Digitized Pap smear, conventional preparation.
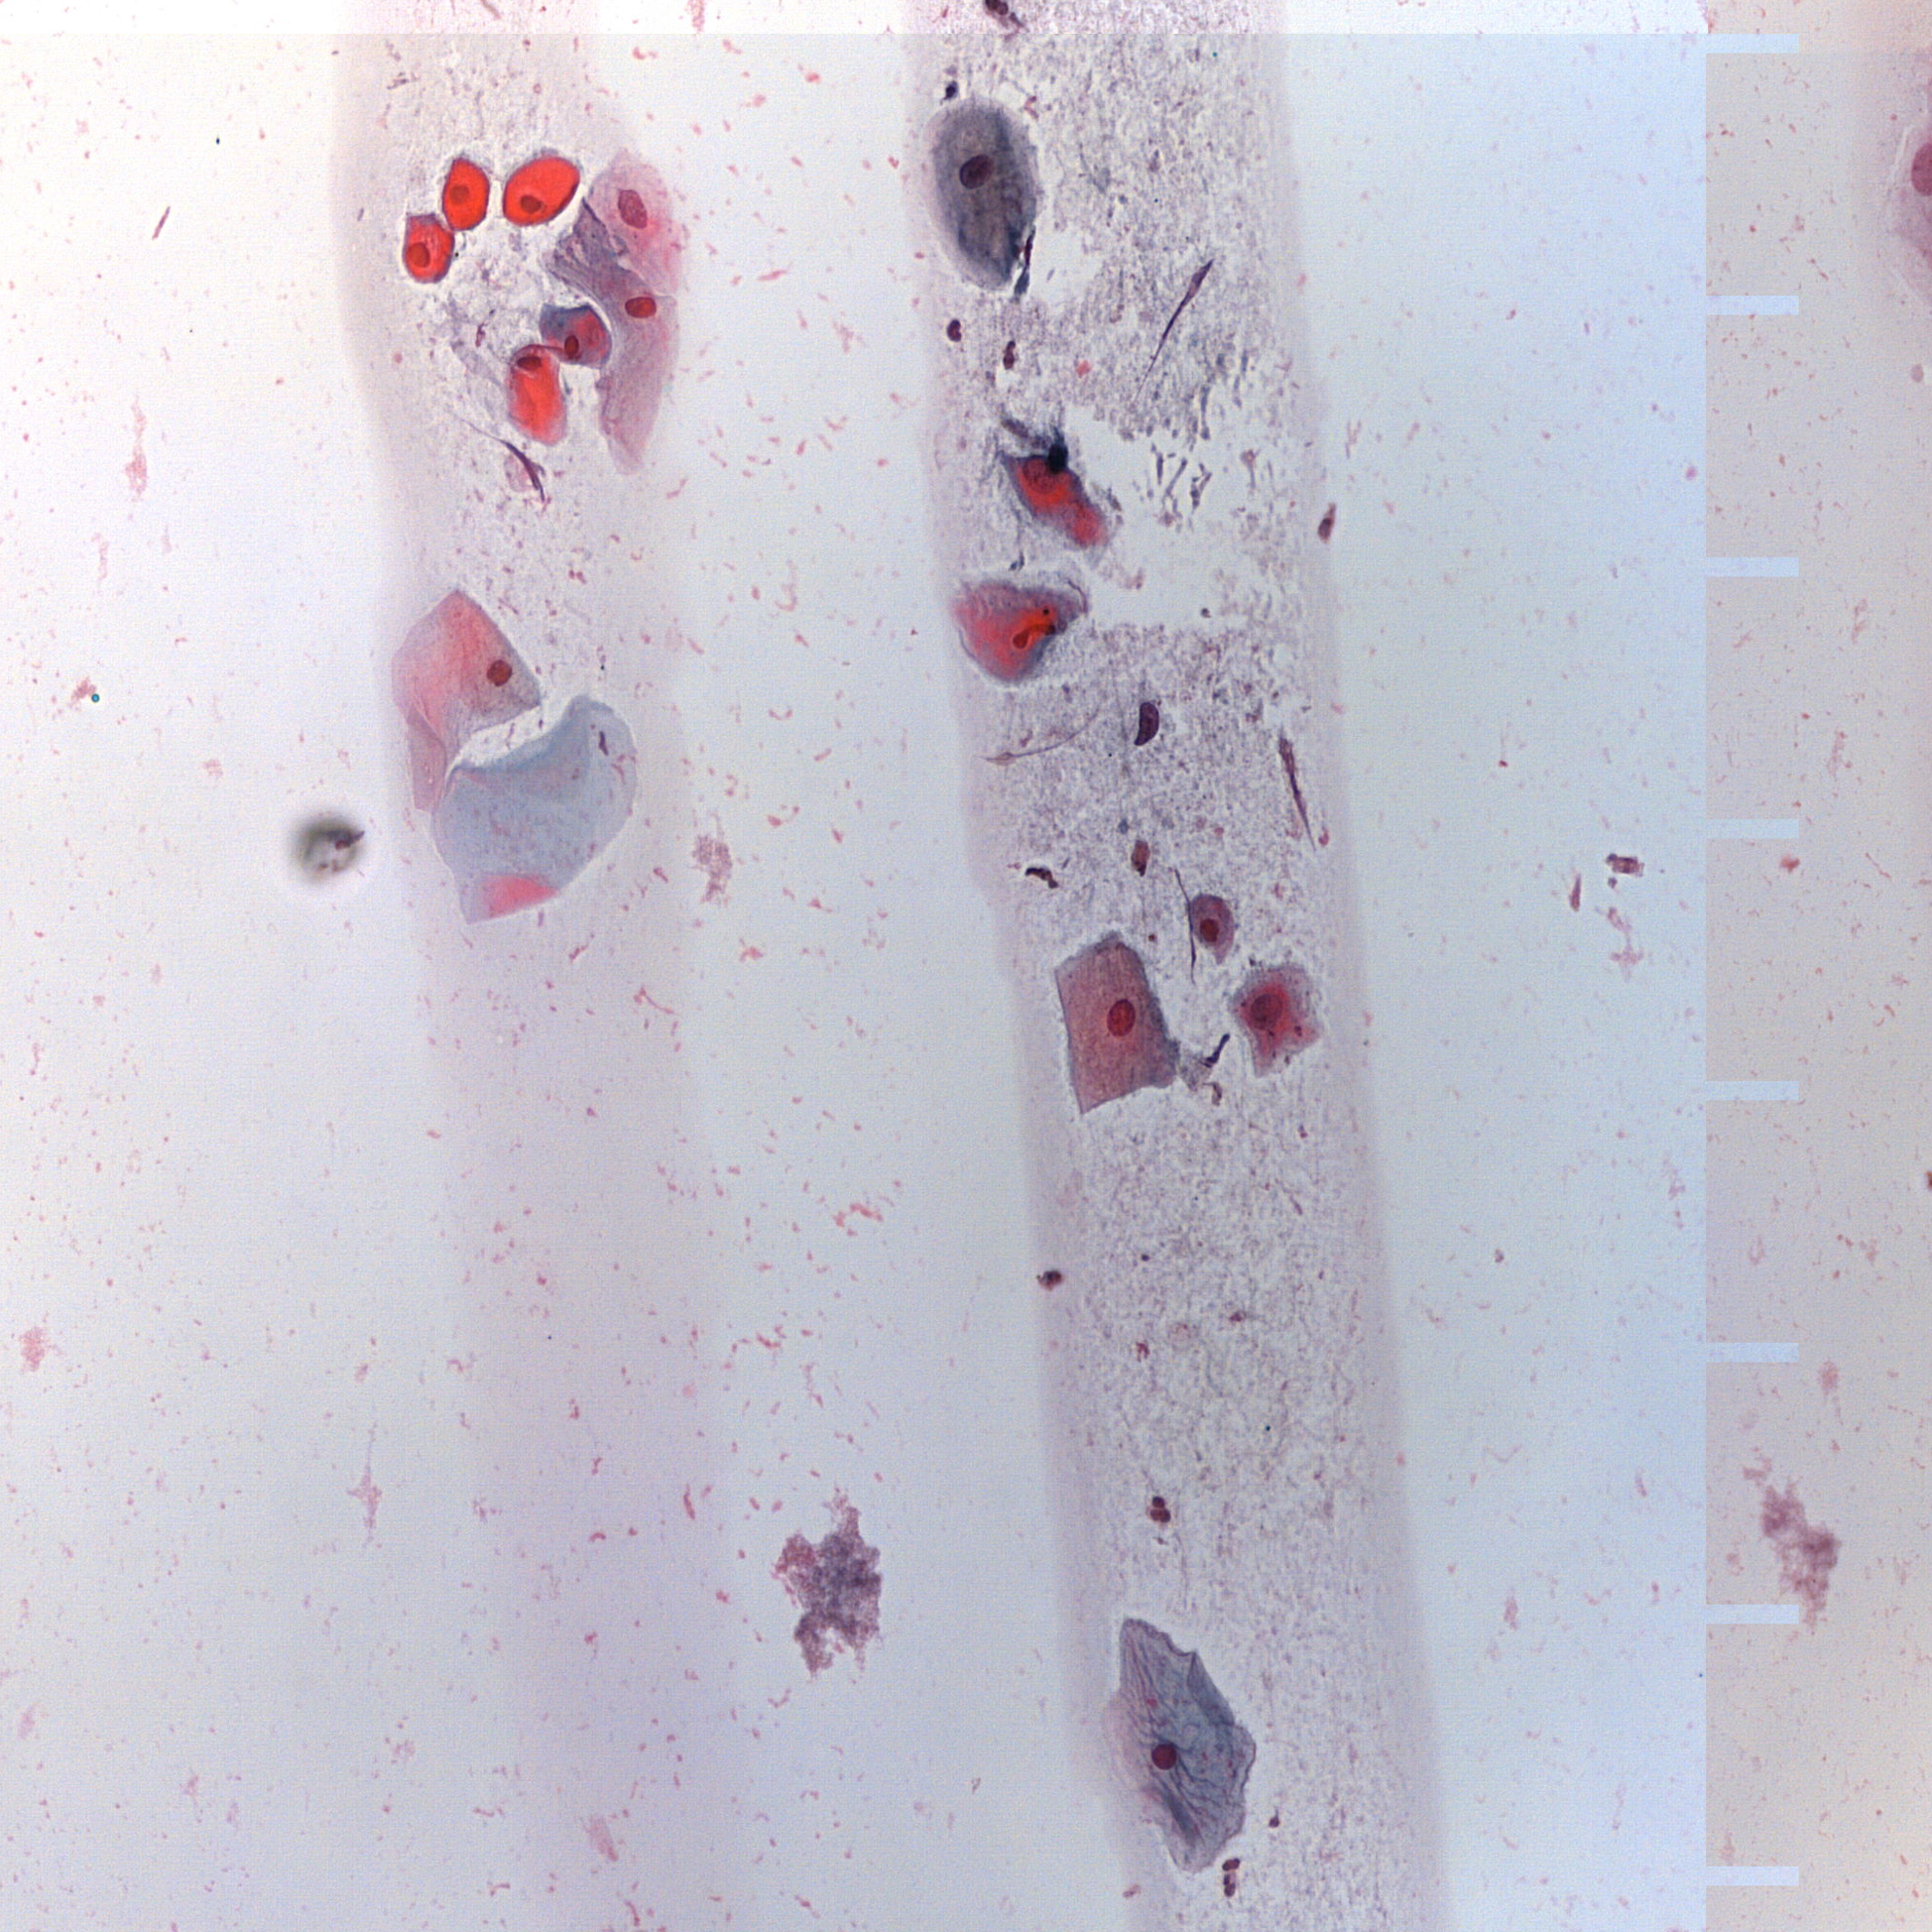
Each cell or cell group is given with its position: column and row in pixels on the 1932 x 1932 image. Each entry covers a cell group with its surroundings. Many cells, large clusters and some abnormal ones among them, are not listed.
1. Normal cells (NILM): column 981, row 180
2. Abnormal epithelial cells: column 623, row 247
3. Normal cells (NILM): column 465, row 661
4. Normal cells (NILM): column 1118, row 1019
5. Normal cells (NILM): column 1220, row 1745